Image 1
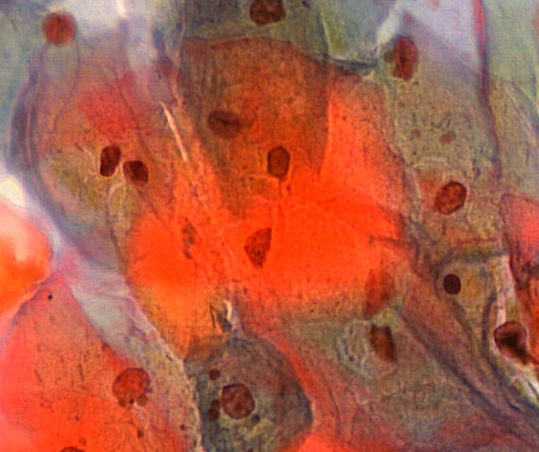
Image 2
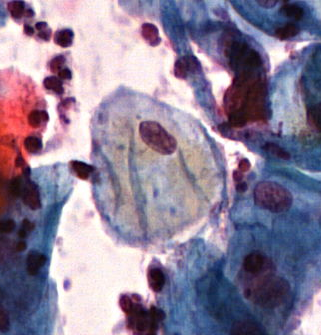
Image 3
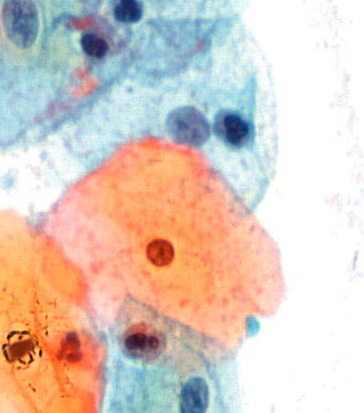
Conventional Pap smear, Papanicolaou stain, scanned with a 20x objective.
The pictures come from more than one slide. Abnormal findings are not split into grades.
Image 1: normal, NILM
Image 2: normal, NILM
Image 3: normal, NILM